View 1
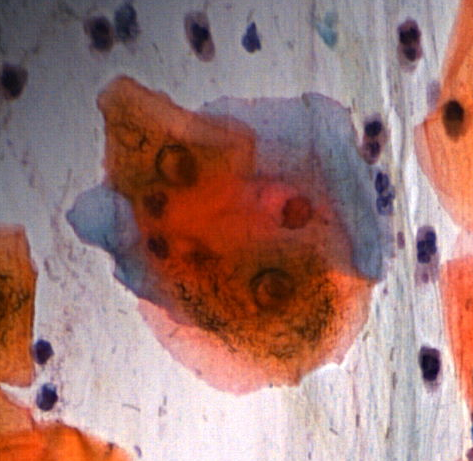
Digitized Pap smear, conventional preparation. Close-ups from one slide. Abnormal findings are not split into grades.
Screening result: normal cells (NILM)
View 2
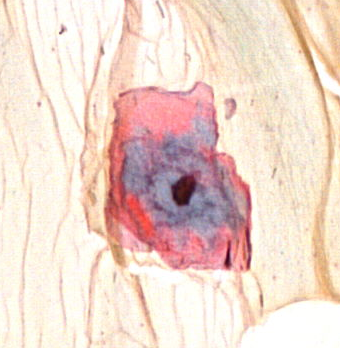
Screening result: normal cells (NILM)
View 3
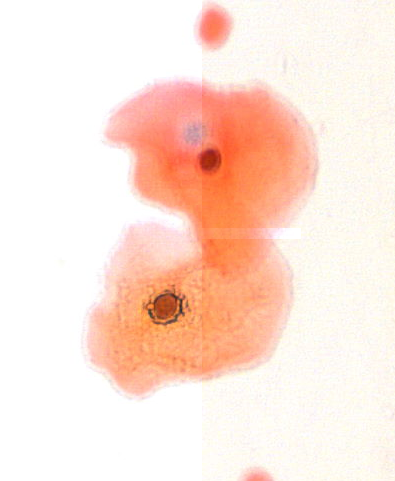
Screening result: normal cells (NILM)